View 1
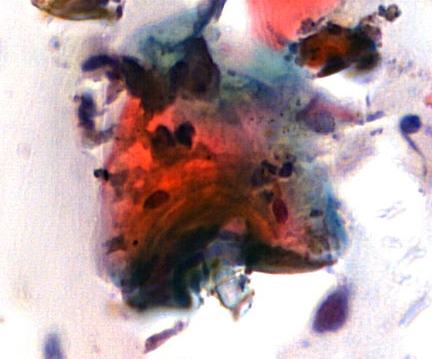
Conventional Pap smear, Papanicolaou stain, scanned with a 20x objective.
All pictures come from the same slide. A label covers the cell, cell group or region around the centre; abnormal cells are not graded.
Read as not suitable for evaluation.
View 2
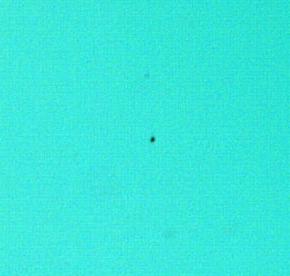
Seen here: not suitable for evaluation.
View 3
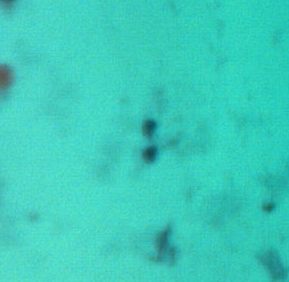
Interpretation: not suitable for evaluation.
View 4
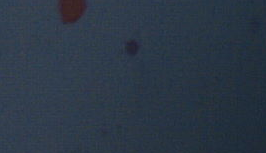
Interpretation: not suitable for evaluation.
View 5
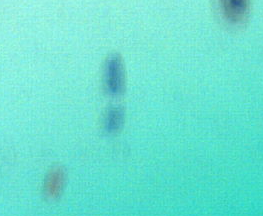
Seen here: not suitable for evaluation.